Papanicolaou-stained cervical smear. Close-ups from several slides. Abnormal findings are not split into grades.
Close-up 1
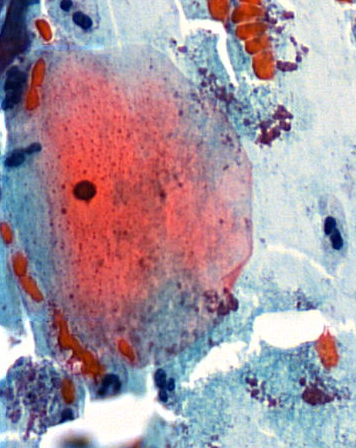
{"screening_result": "normal cells (NILM)"}
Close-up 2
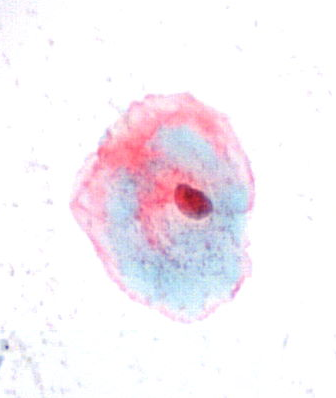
{"screening_result": "normal cells (NILM)"}
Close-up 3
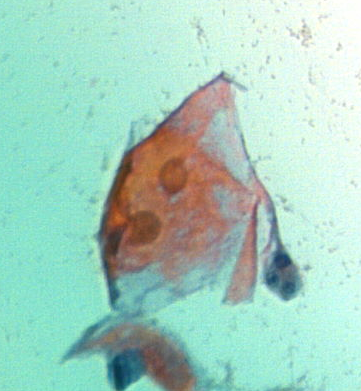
{"screening_result": "normal cells (NILM)"}
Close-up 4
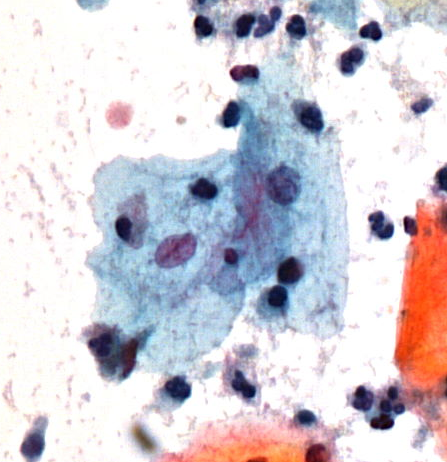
{"screening_result": "normal cells (NILM)"}
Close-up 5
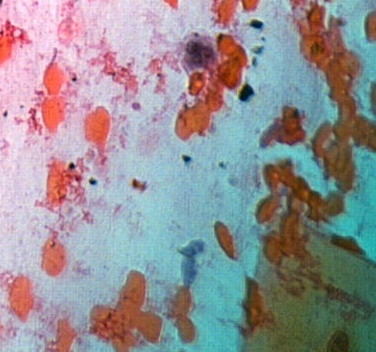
{"screening_result": "not interpretable"}